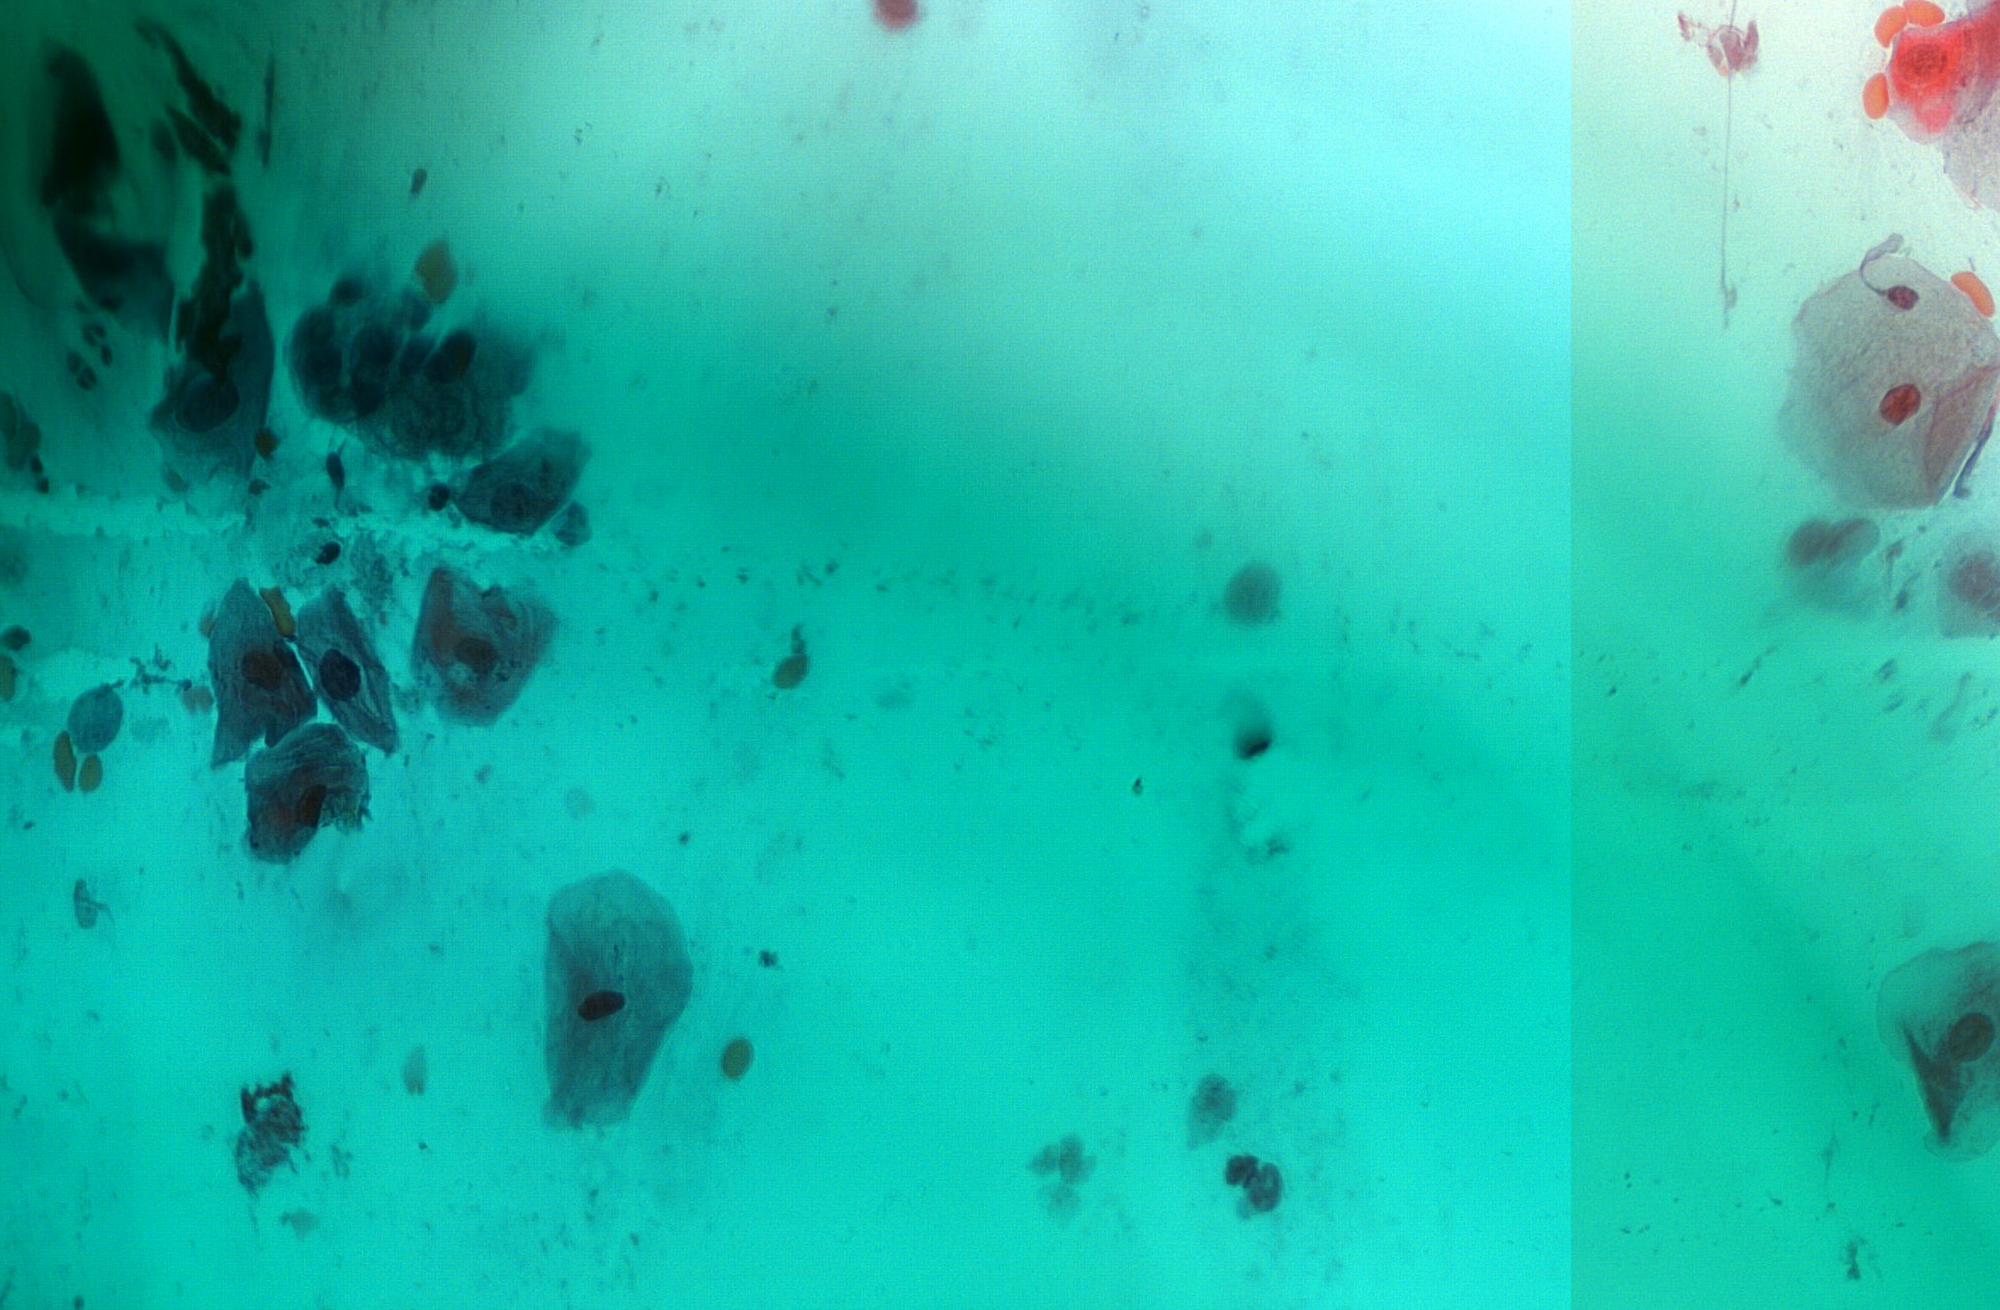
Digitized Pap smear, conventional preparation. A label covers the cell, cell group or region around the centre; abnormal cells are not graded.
Screening result: epithelial cell abnormality